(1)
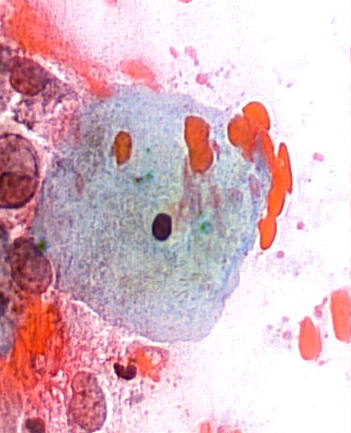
Digitized Pap smear, conventional preparation.
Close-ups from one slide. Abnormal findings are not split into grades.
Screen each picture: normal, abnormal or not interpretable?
Read as negative for intraepithelial lesion or malignancy (NILM).
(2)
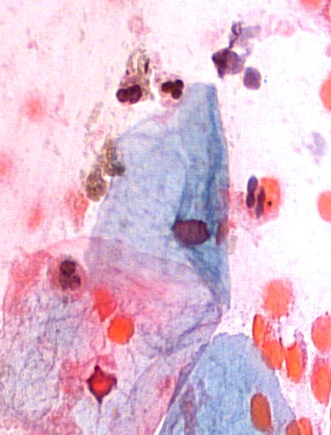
Negative for intraepithelial lesion or malignancy (NILM).
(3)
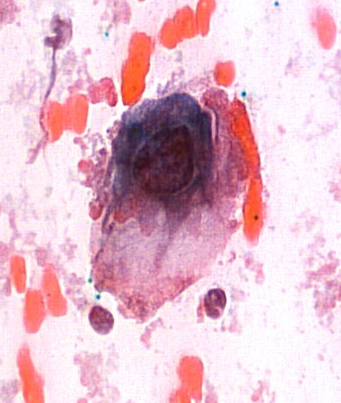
Read as abnormal cells (epithelial cell abnormality).